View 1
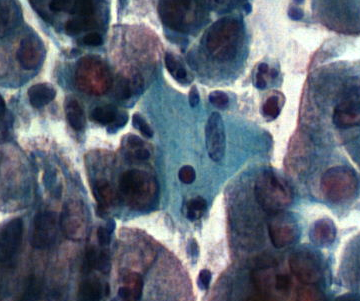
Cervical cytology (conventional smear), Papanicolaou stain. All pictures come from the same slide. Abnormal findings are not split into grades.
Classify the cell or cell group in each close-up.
Interpretation: abnormal epithelial cells.
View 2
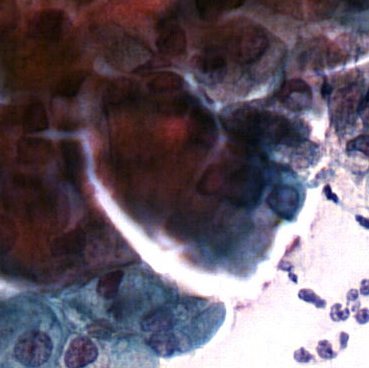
Interpretation: abnormal epithelial cells.
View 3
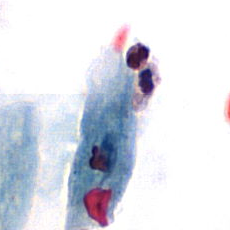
No epithelial abnormality (NILM).
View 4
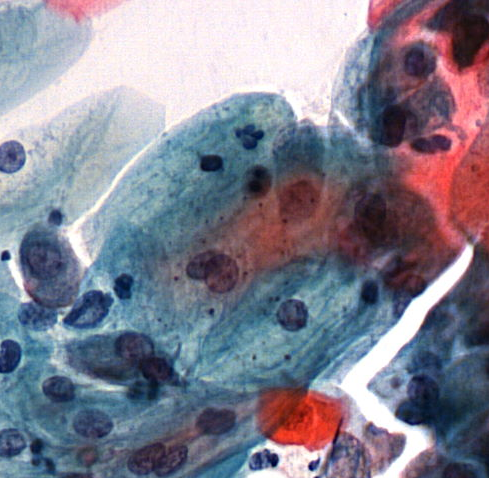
Abnormal epithelial cells.
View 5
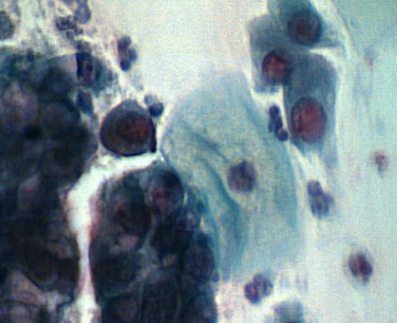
No epithelial abnormality (NILM).